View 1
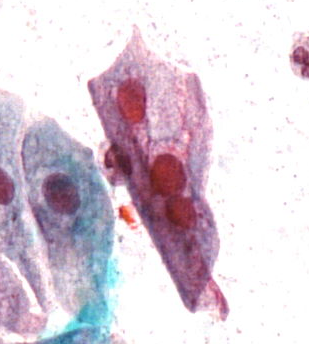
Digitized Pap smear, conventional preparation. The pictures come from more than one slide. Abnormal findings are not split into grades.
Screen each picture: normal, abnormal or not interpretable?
Negative for intraepithelial lesion or malignancy (NILM).
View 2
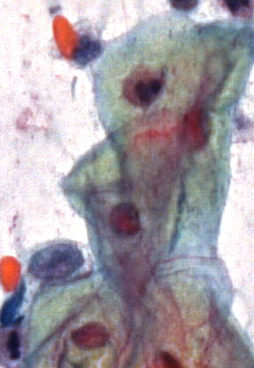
Interpretation: negative for intraepithelial lesion or malignancy (NILM).
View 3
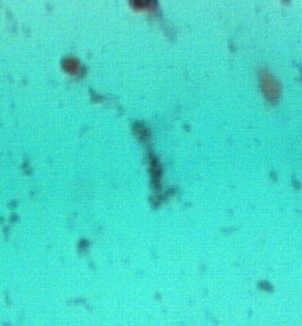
Classified as not interpretable.
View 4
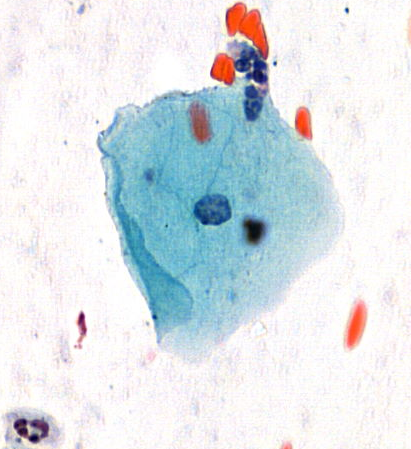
Negative for intraepithelial lesion or malignancy (NILM).